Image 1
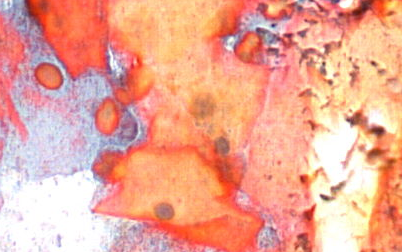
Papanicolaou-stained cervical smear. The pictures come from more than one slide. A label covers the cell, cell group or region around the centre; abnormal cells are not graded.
{"screening_result": "normal cells (NILM)"}
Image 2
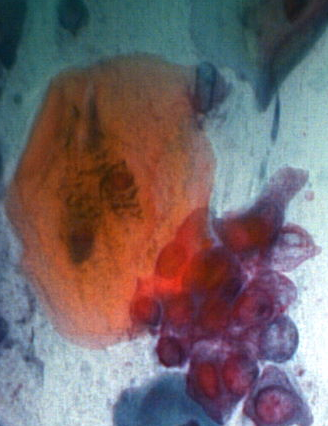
{"screening_result": "normal cells (NILM)"}
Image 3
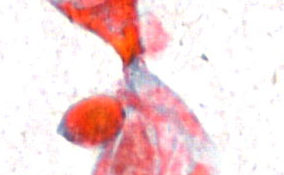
{"screening_result": "not interpretable"}
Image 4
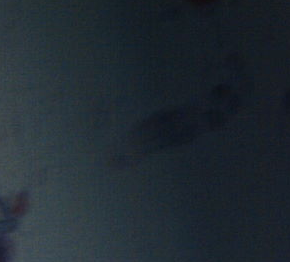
{"screening_result": "not interpretable"}
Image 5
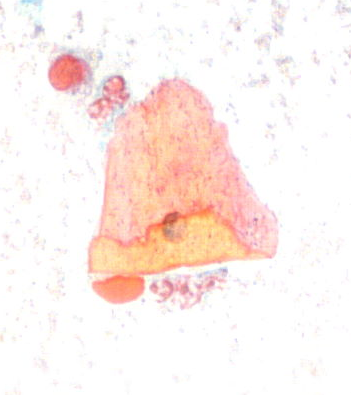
{"screening_result": "not interpretable"}